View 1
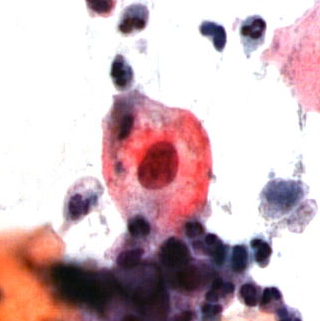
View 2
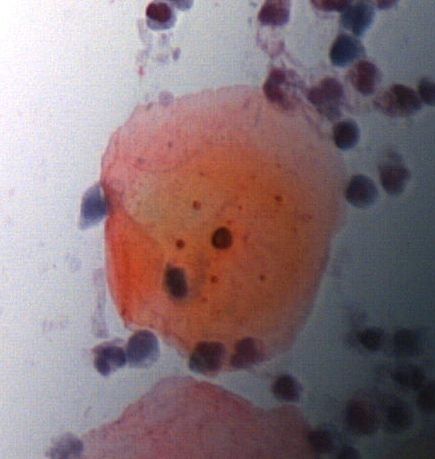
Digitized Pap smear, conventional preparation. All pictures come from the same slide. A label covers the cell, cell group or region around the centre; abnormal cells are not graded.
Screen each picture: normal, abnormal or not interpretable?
View 1: abnormal cells (epithelial cell abnormality)
View 2: normal cells (NILM)